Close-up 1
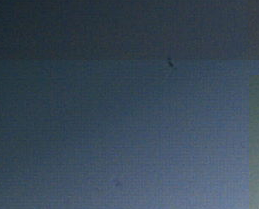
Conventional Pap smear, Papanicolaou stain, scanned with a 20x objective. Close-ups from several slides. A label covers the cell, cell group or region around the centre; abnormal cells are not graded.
Classified as not interpretable.
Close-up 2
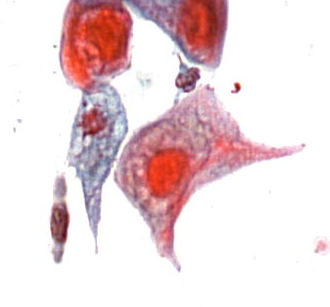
Seen here: epithelial cell abnormality.
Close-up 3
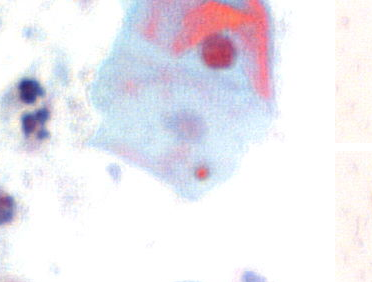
Read as not interpretable.
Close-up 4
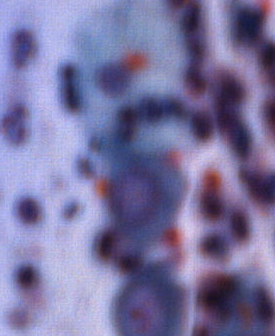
Seen here: not interpretable.